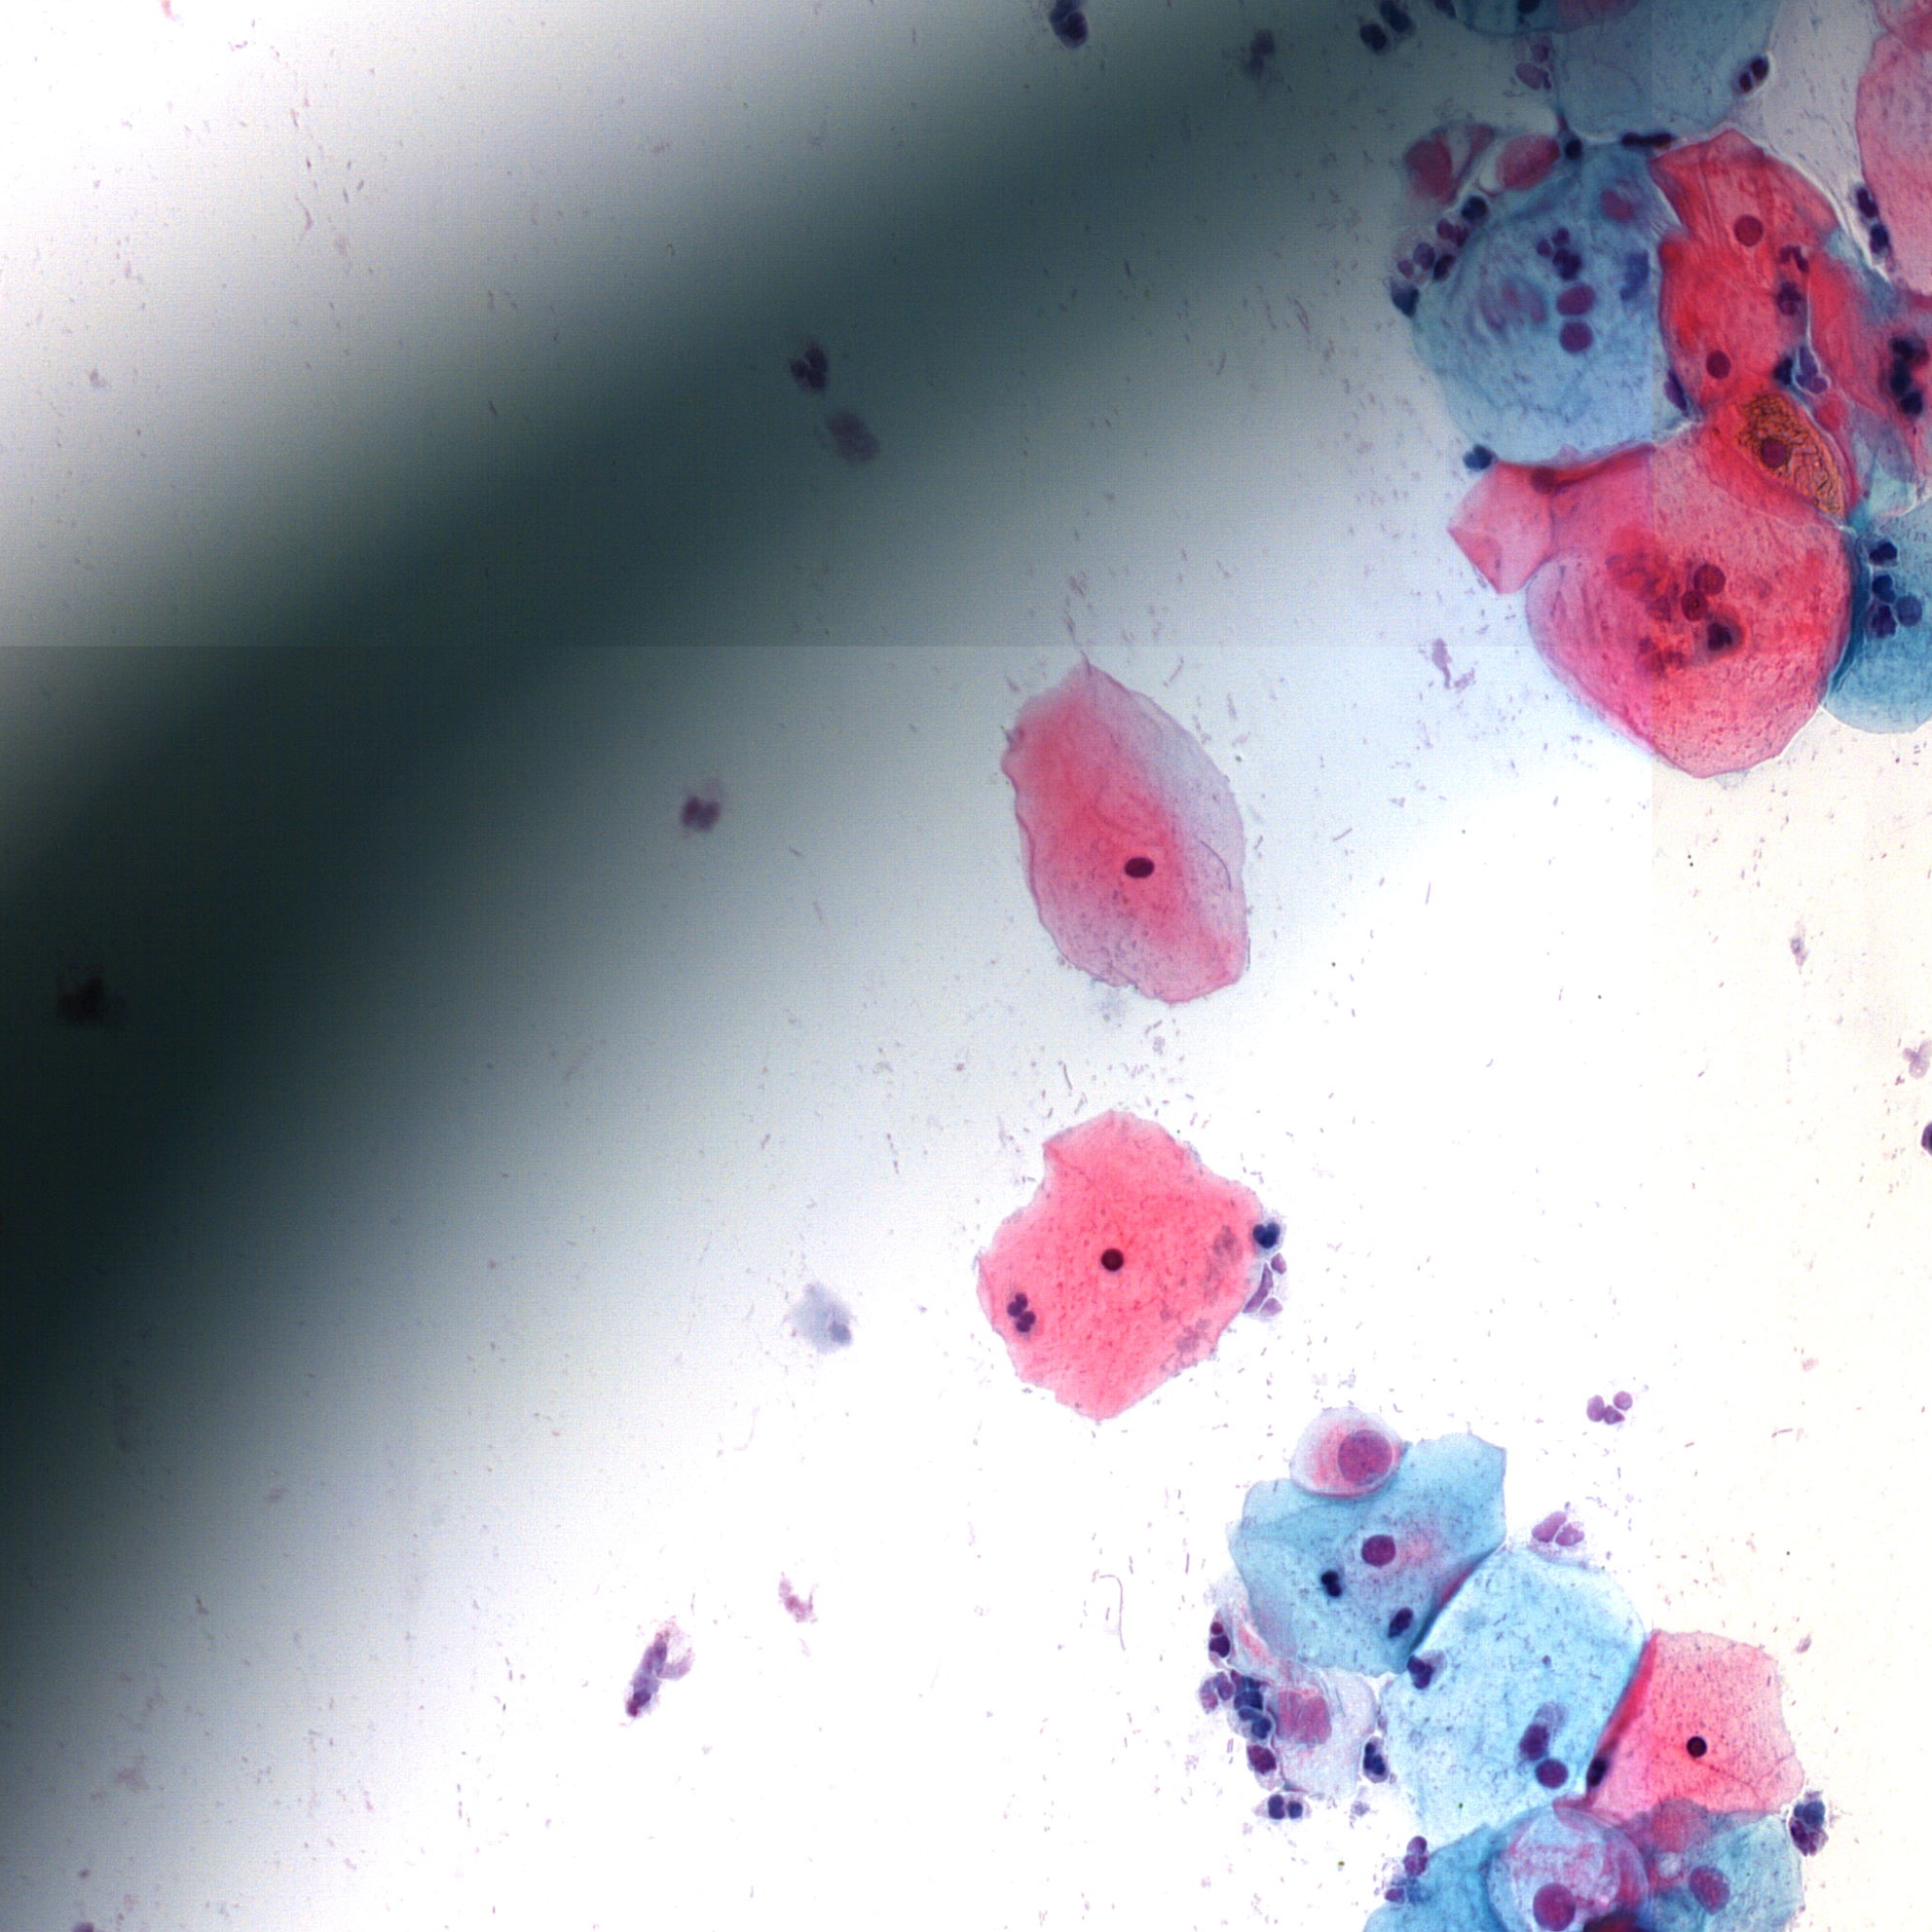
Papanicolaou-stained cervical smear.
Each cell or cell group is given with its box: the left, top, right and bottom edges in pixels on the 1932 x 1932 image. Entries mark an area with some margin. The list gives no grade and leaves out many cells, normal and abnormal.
Epithelial cell abnormality at left=1131, top=1341, right=1600, bottom=1832